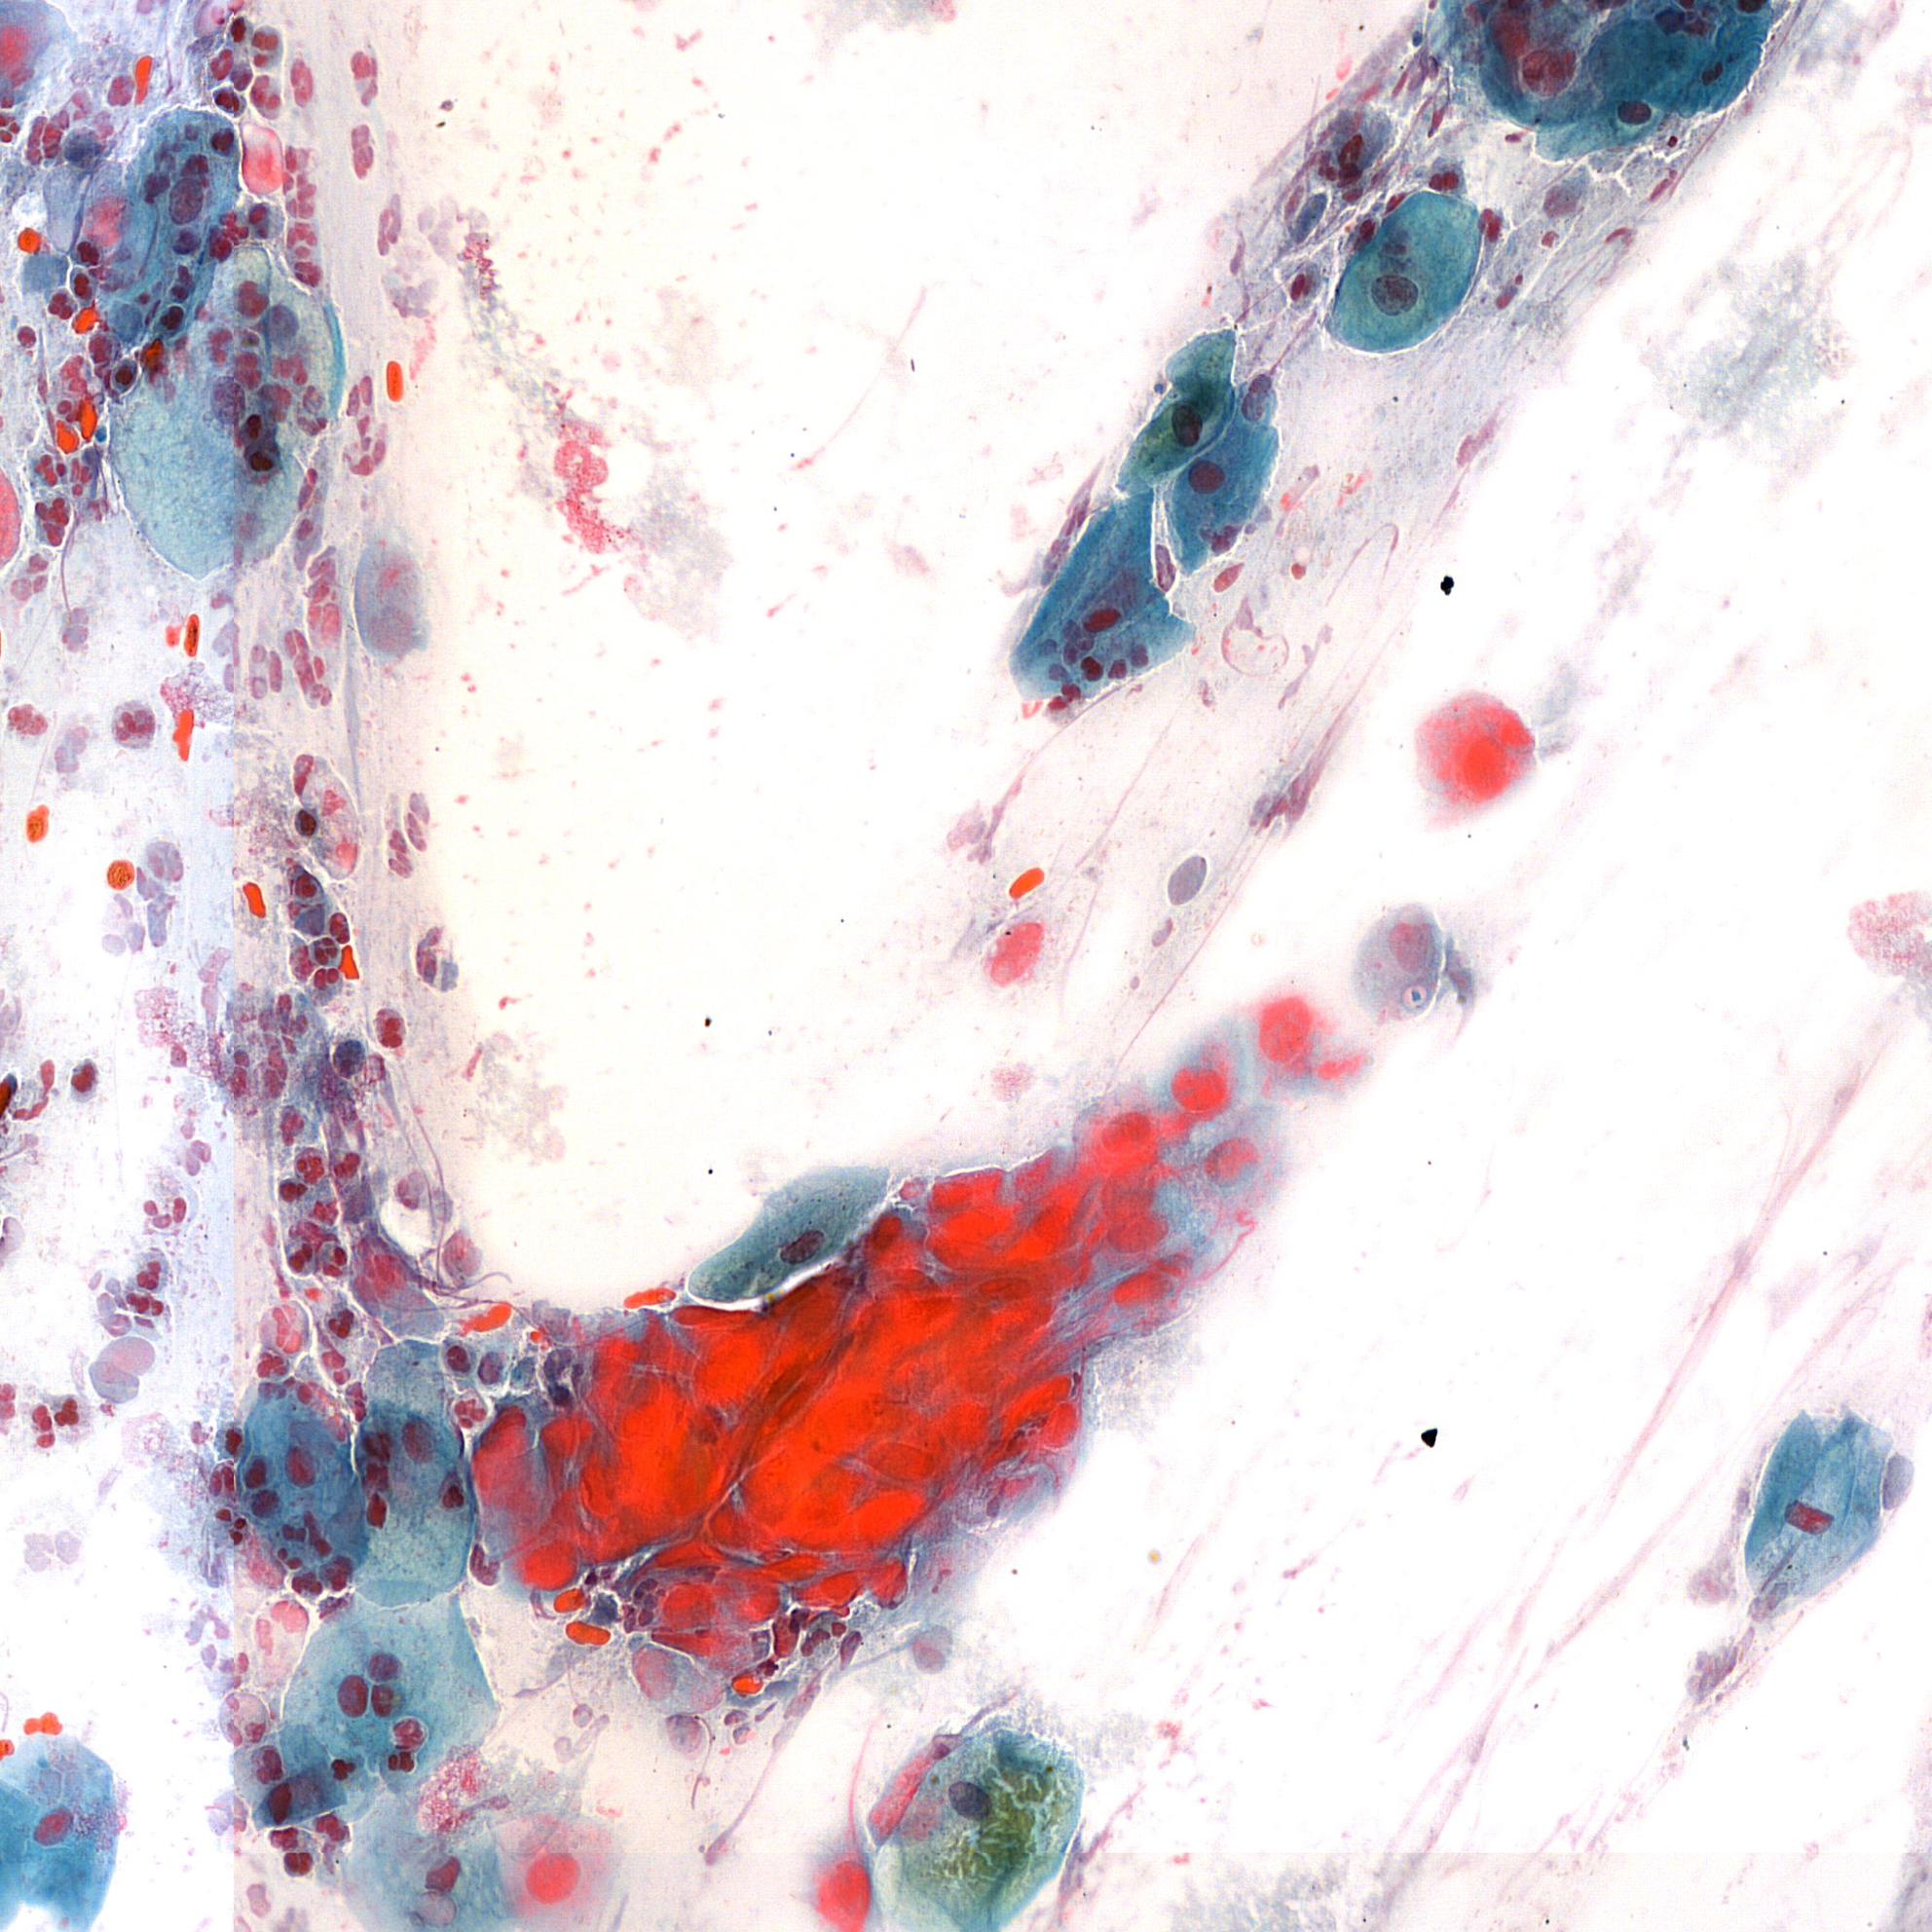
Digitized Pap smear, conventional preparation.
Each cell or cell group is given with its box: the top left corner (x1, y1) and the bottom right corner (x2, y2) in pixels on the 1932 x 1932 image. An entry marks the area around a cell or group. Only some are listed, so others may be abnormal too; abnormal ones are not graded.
- x1=1652, y1=1320, x2=1931, y2=1687: normal, NILM